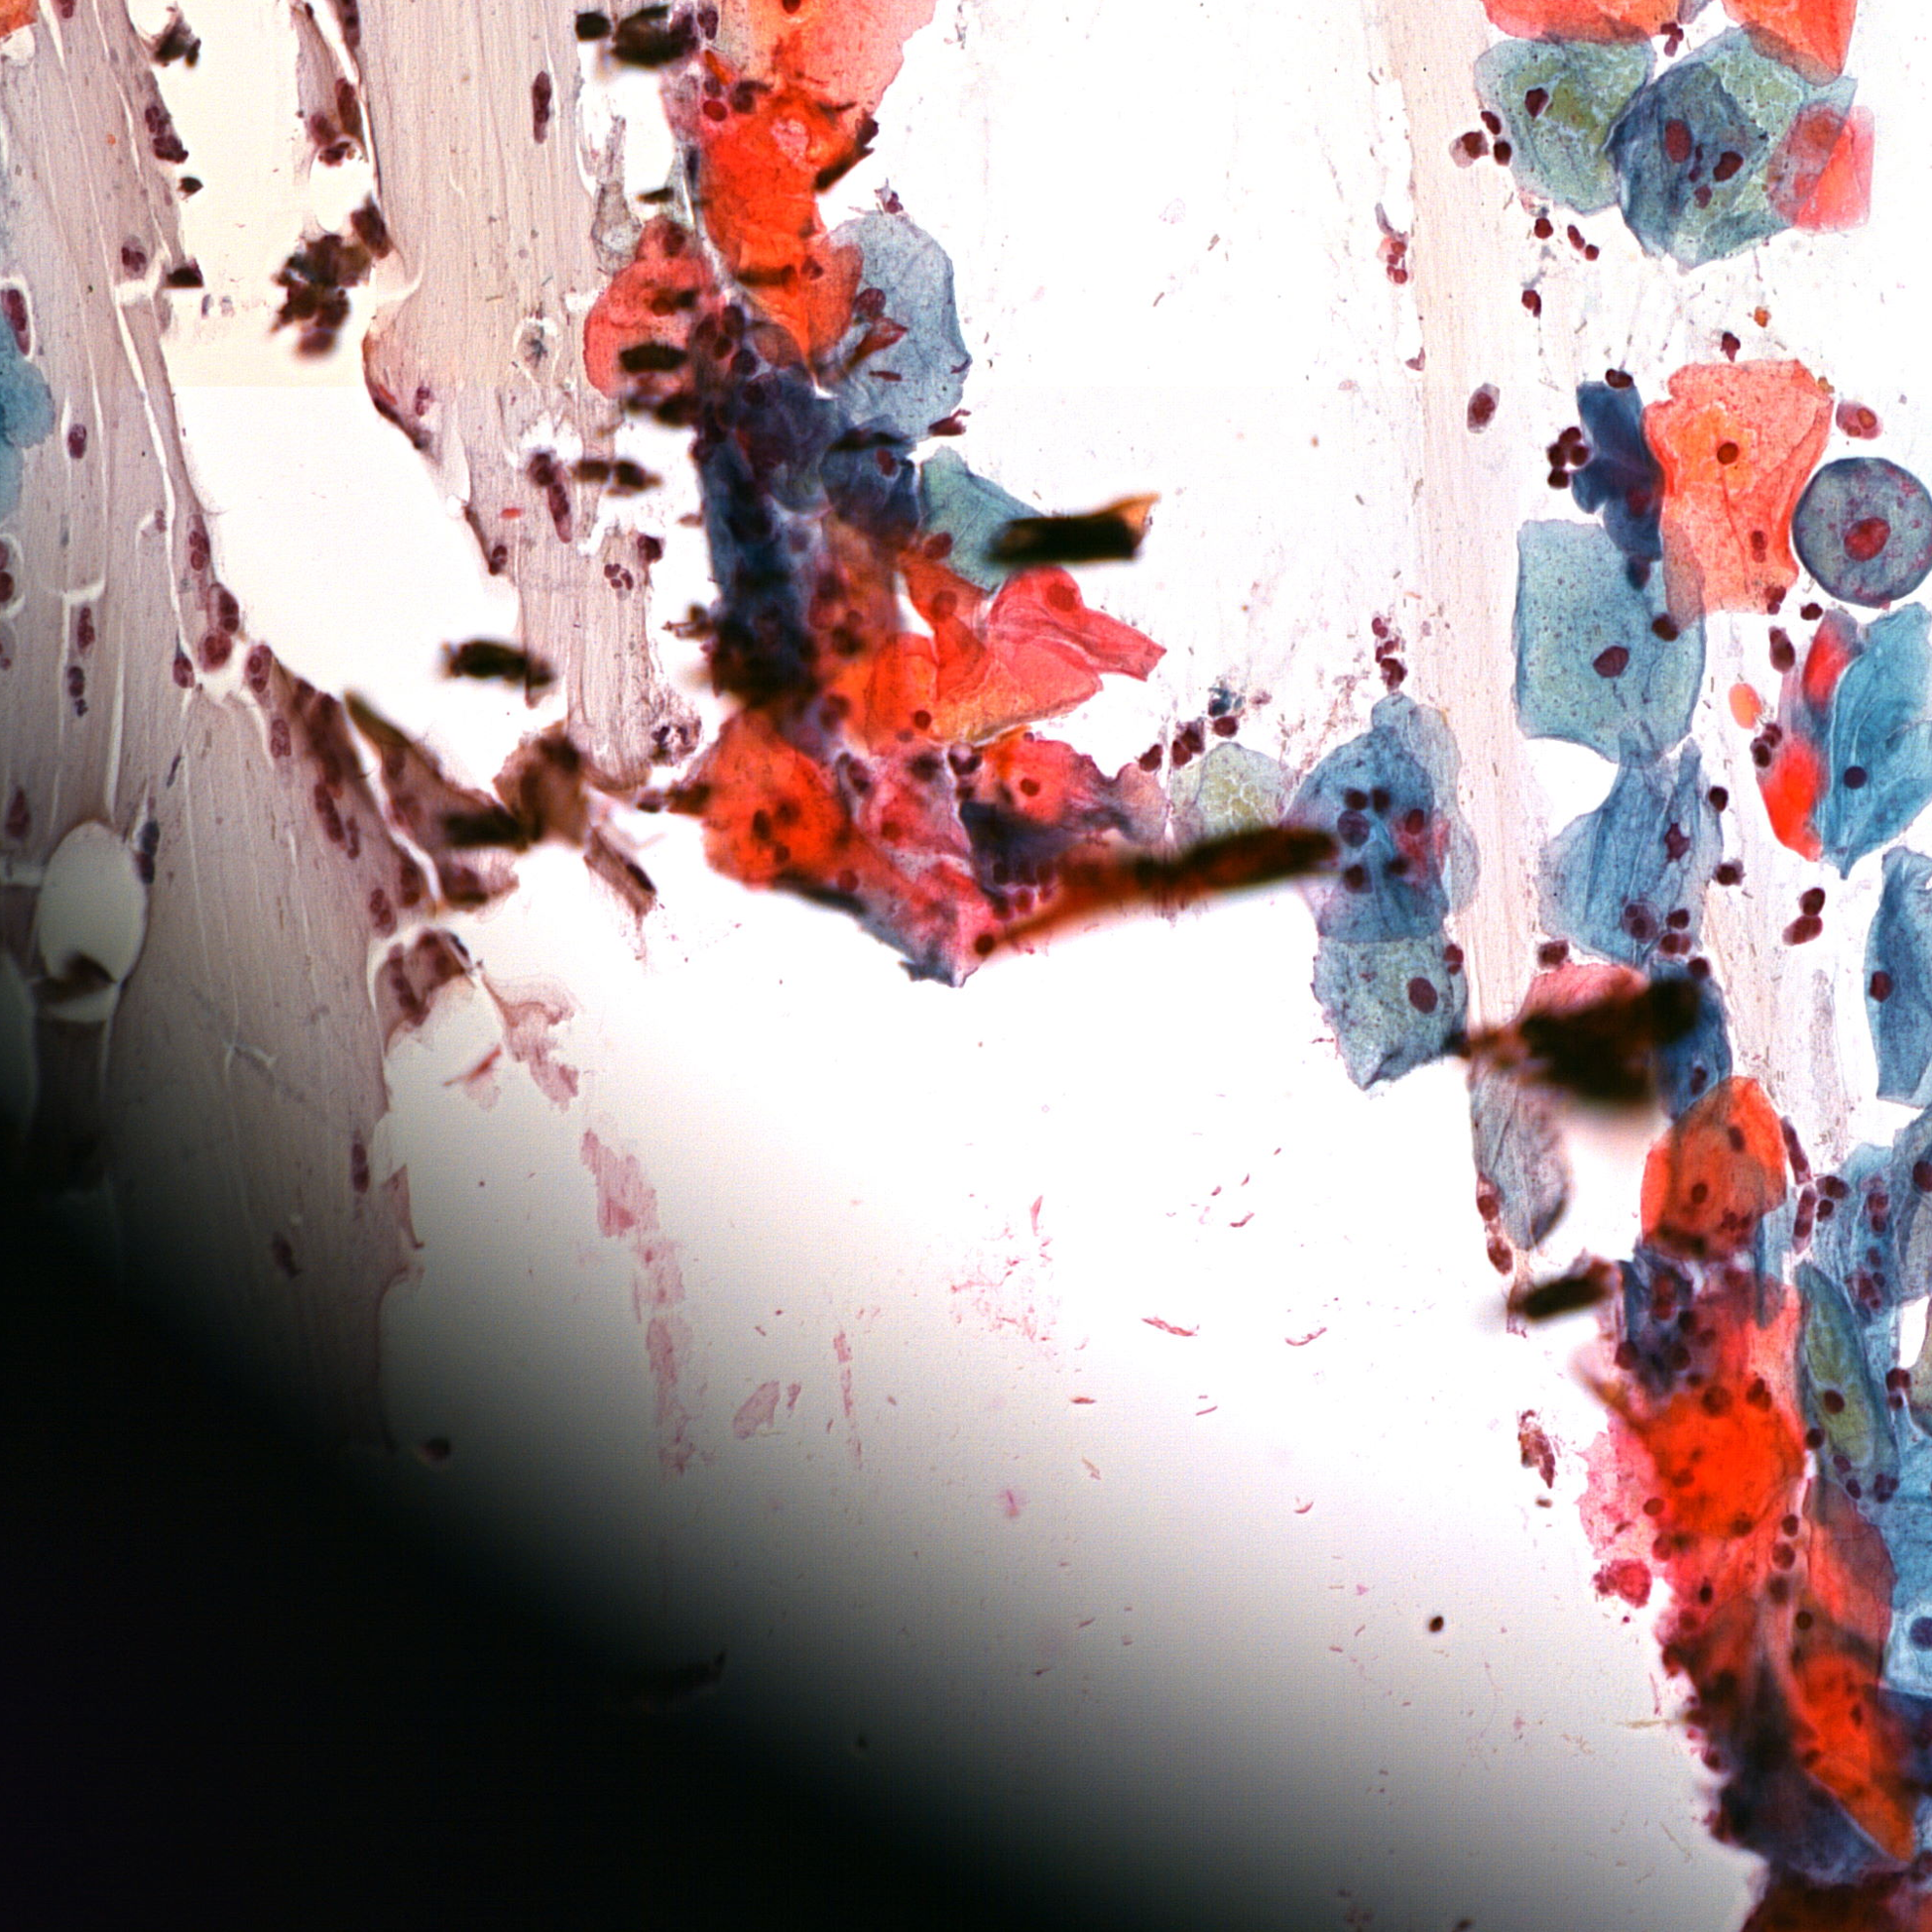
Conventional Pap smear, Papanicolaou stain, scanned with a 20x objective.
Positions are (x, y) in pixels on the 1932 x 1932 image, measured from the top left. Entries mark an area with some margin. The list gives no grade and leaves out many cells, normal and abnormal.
Normal, NILM: (1659, 173); (1374, 892); (1903, 988)
Unsuitable for assessment: (22, 406)